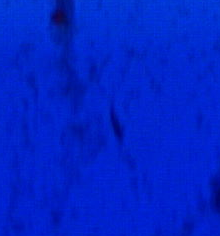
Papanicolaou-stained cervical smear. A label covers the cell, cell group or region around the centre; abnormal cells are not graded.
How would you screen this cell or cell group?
Interpretation: not interpretable.